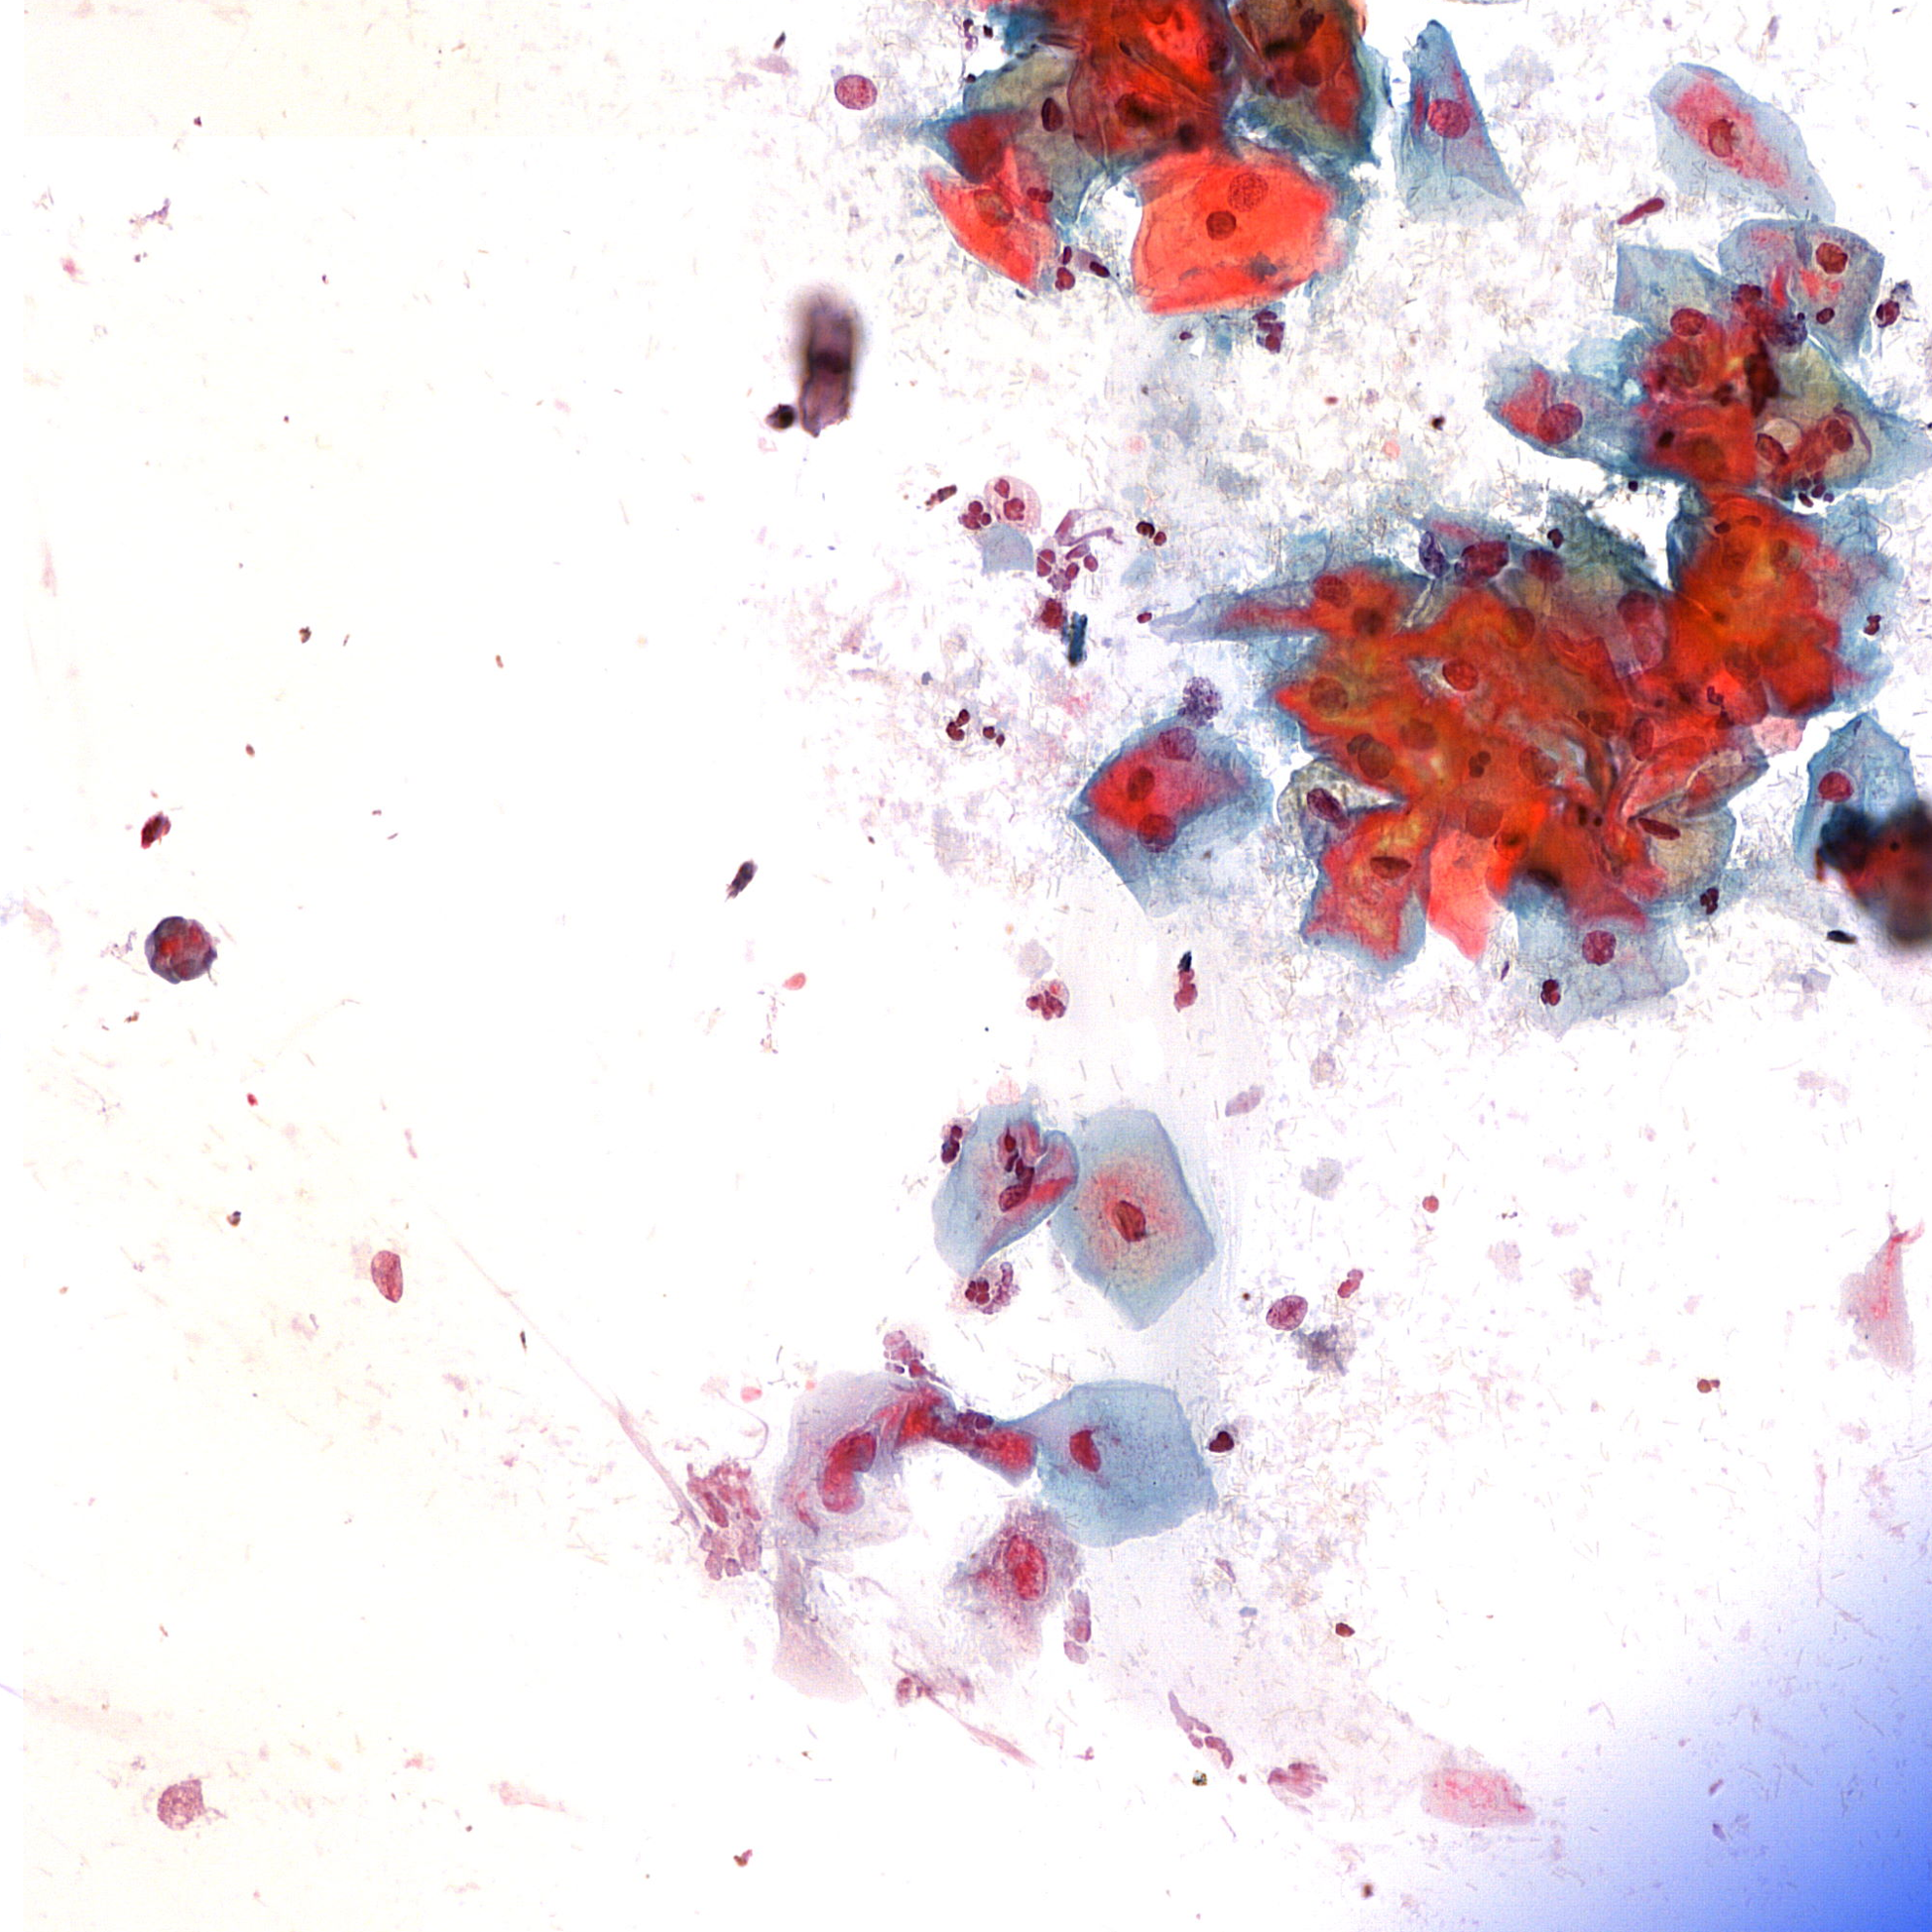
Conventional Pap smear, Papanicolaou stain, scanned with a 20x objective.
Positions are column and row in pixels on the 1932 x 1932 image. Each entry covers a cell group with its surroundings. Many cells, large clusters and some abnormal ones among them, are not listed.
Normal, NILM at column 1306, row 79
Normal, NILM at column 1033, row 128
Normal, NILM at column 1459, row 135
Normal, NILM at column 1571, row 407
Normal, NILM at column 1574, row 595
Normal, NILM at column 1178, row 809
Normal, NILM at column 1870, row 835
Normal, NILM at column 1337, row 909
Normal, NILM at column 1077, row 1210
Normal, NILM at column 1110, row 1460
Abnormal cells (epithelial cell abnormality) at column 836, row 1476